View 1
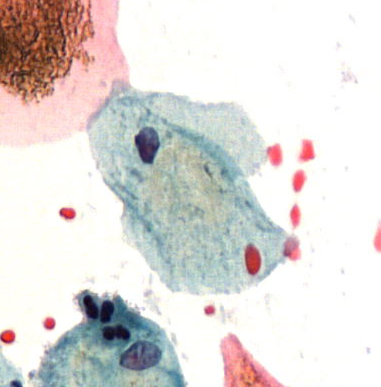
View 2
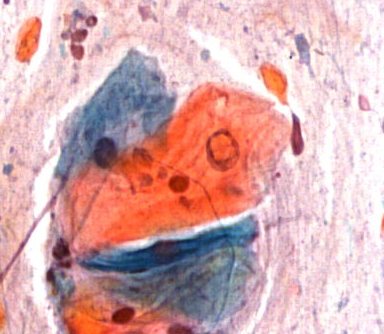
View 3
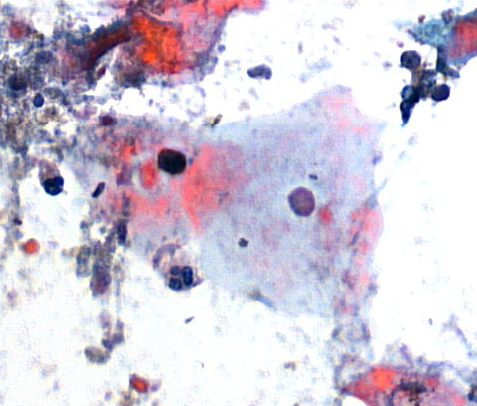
Digitized Pap smear, conventional preparation.
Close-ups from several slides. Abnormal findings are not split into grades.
View 1: normal, NILM
View 2: normal, NILM
View 3: normal, NILM